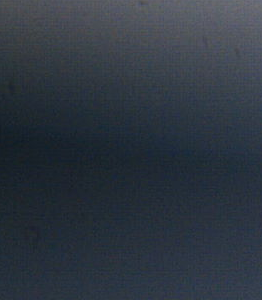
Digitized Pap smear, conventional preparation.
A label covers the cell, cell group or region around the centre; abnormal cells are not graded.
Interpretation: not suitable for evaluation.